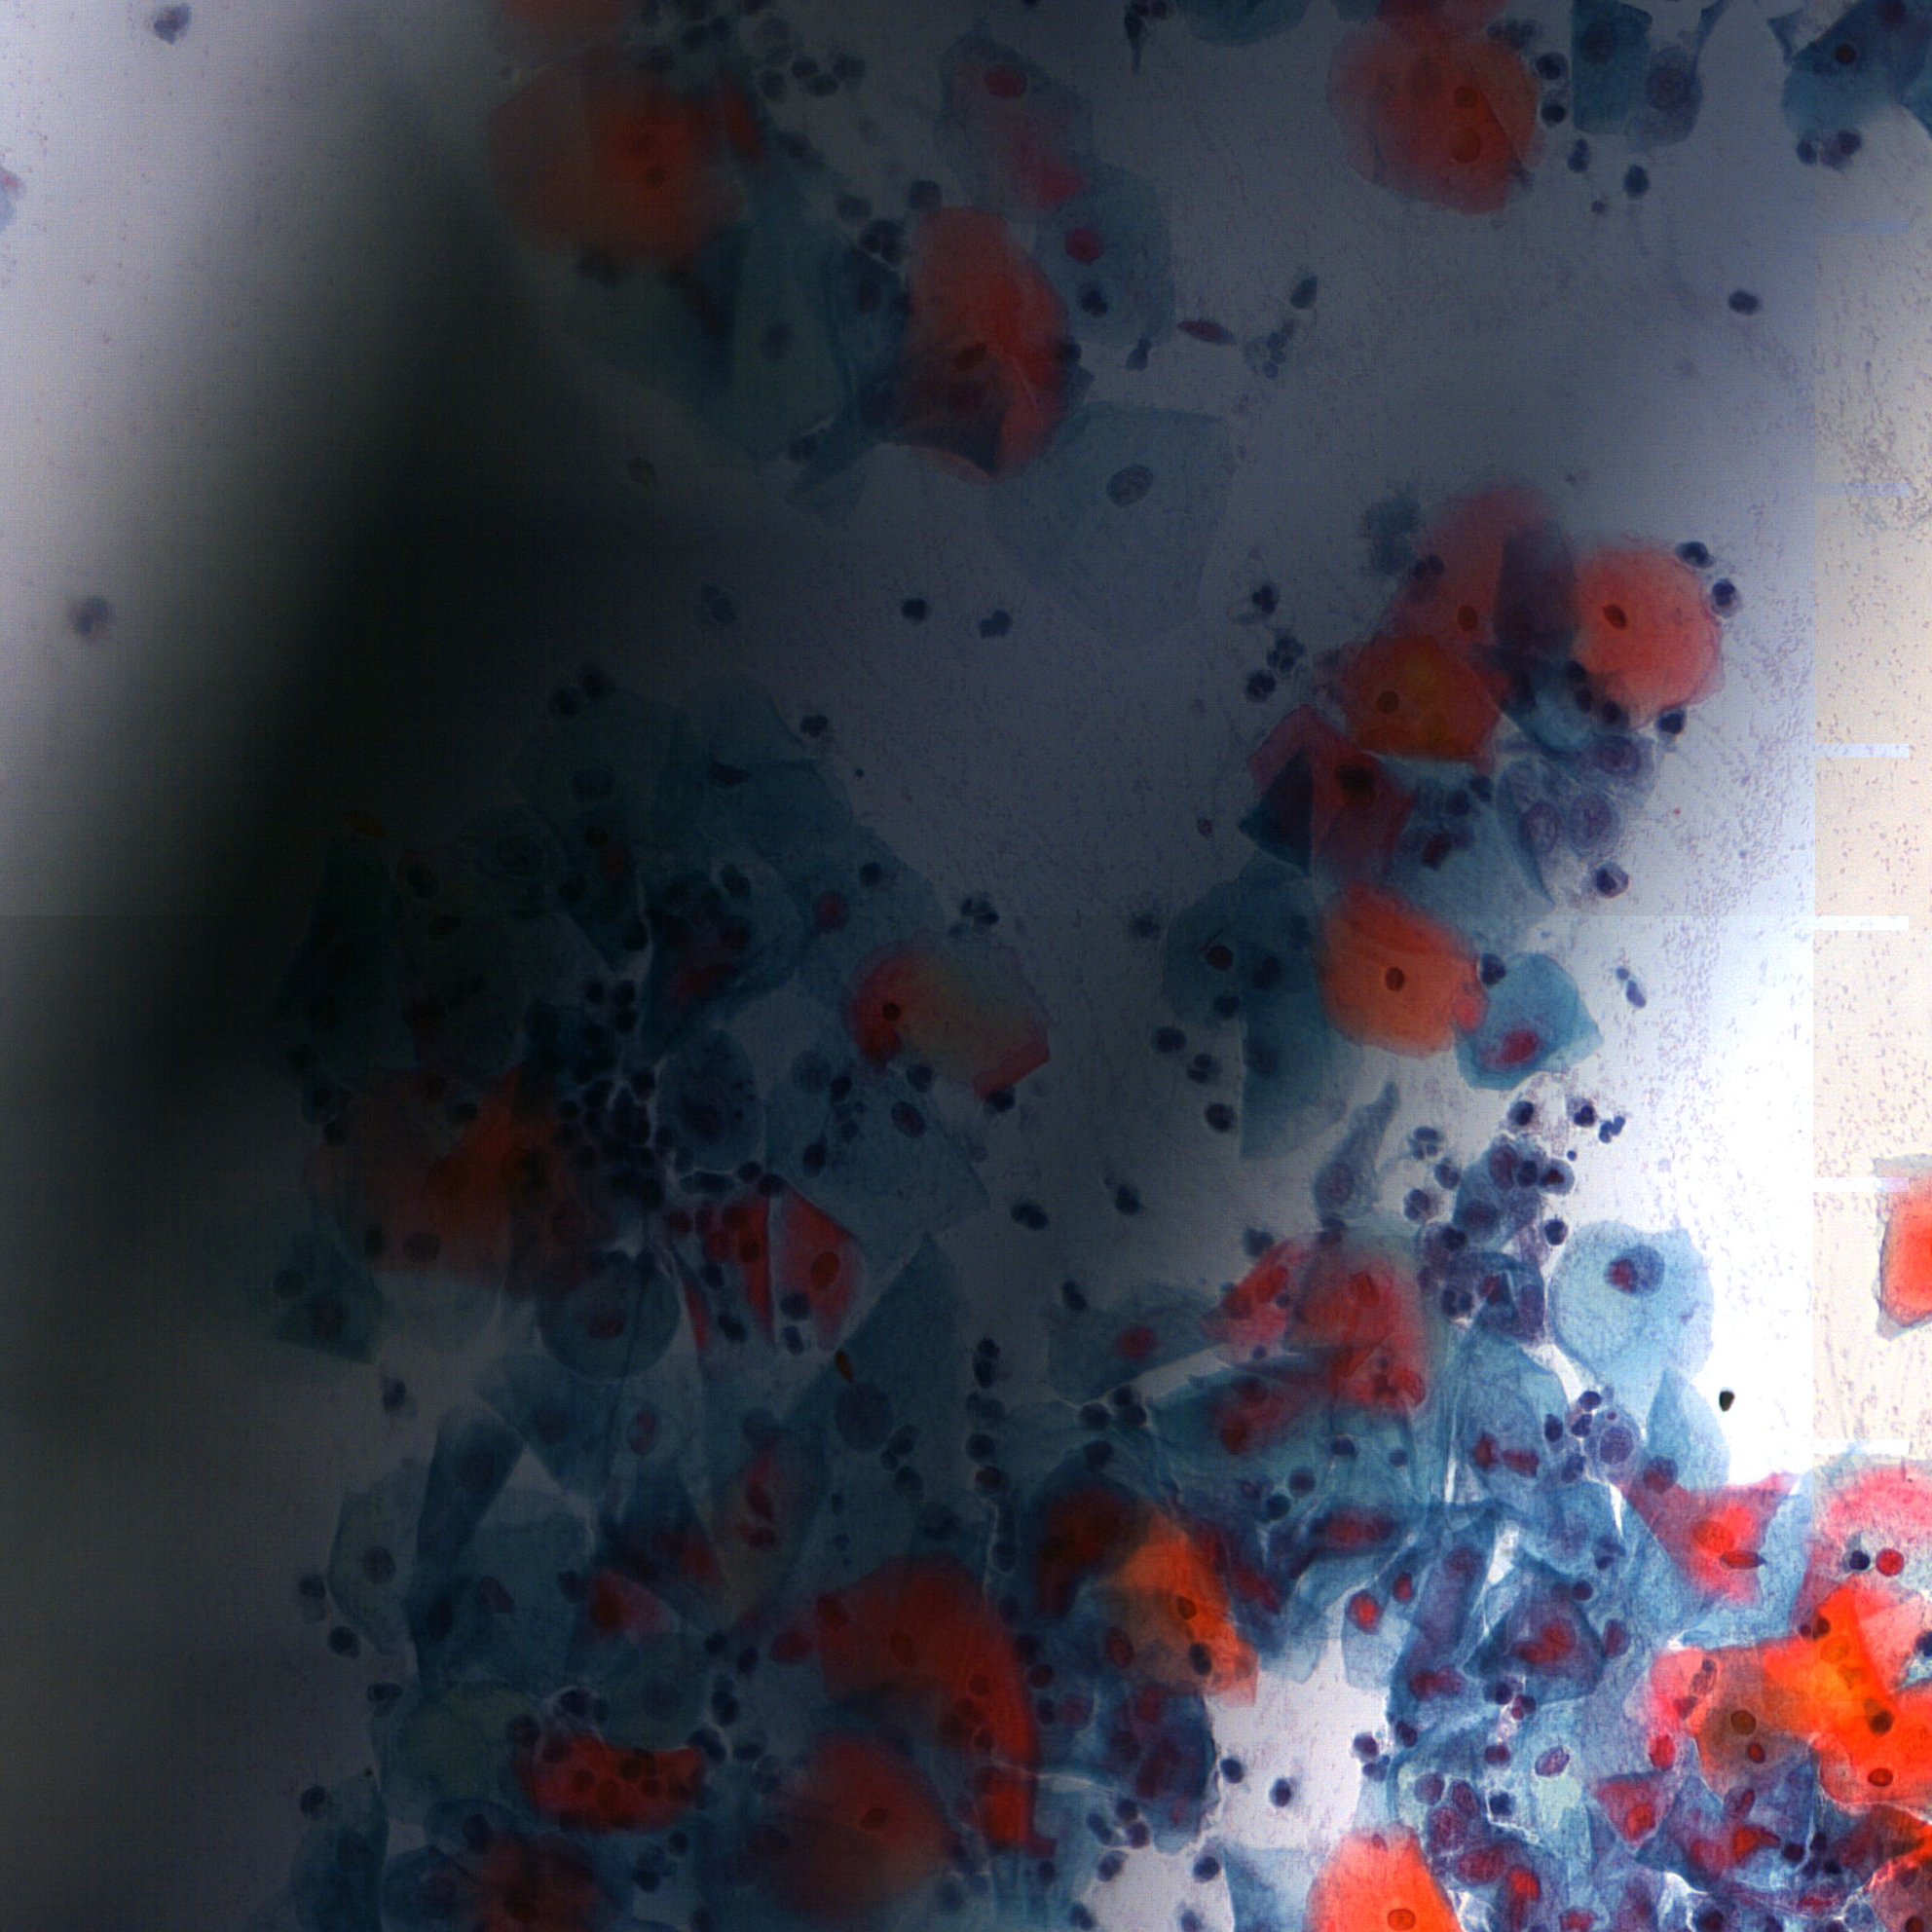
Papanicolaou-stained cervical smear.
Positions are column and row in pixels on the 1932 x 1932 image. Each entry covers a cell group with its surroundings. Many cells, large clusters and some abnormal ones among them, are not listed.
Normal cells (NILM) at column 1646, row 626
Normal cells (NILM) at column 1471, row 995
Normal cells (NILM) at column 1615, row 1328
Normal cells (NILM) at column 1641, row 1563
Normal cells (NILM) at column 1172, row 1600
Abnormal epithelial cells at column 1438, row 1899